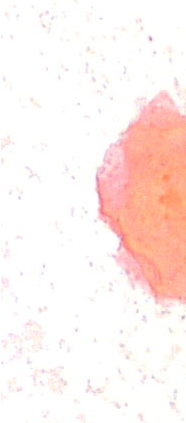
Digitized Pap smear, conventional preparation.
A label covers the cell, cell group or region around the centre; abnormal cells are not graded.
Read as not interpretable.